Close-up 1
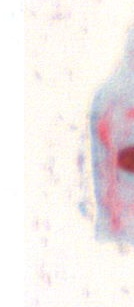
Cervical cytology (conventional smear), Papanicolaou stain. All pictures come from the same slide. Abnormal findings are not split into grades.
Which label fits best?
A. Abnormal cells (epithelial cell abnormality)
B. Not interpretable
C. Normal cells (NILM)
B. Not interpretable
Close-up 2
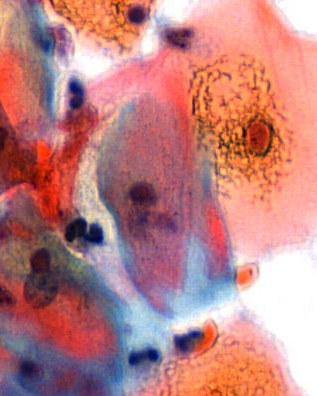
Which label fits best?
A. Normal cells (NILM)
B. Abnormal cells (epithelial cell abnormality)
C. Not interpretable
C. Not interpretable
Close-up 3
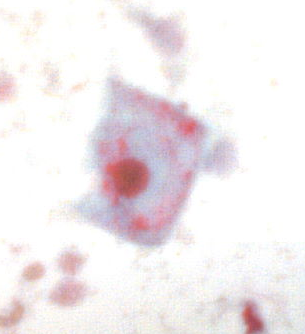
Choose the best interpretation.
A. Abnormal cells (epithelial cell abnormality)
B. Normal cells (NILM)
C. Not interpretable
C. Not interpretable